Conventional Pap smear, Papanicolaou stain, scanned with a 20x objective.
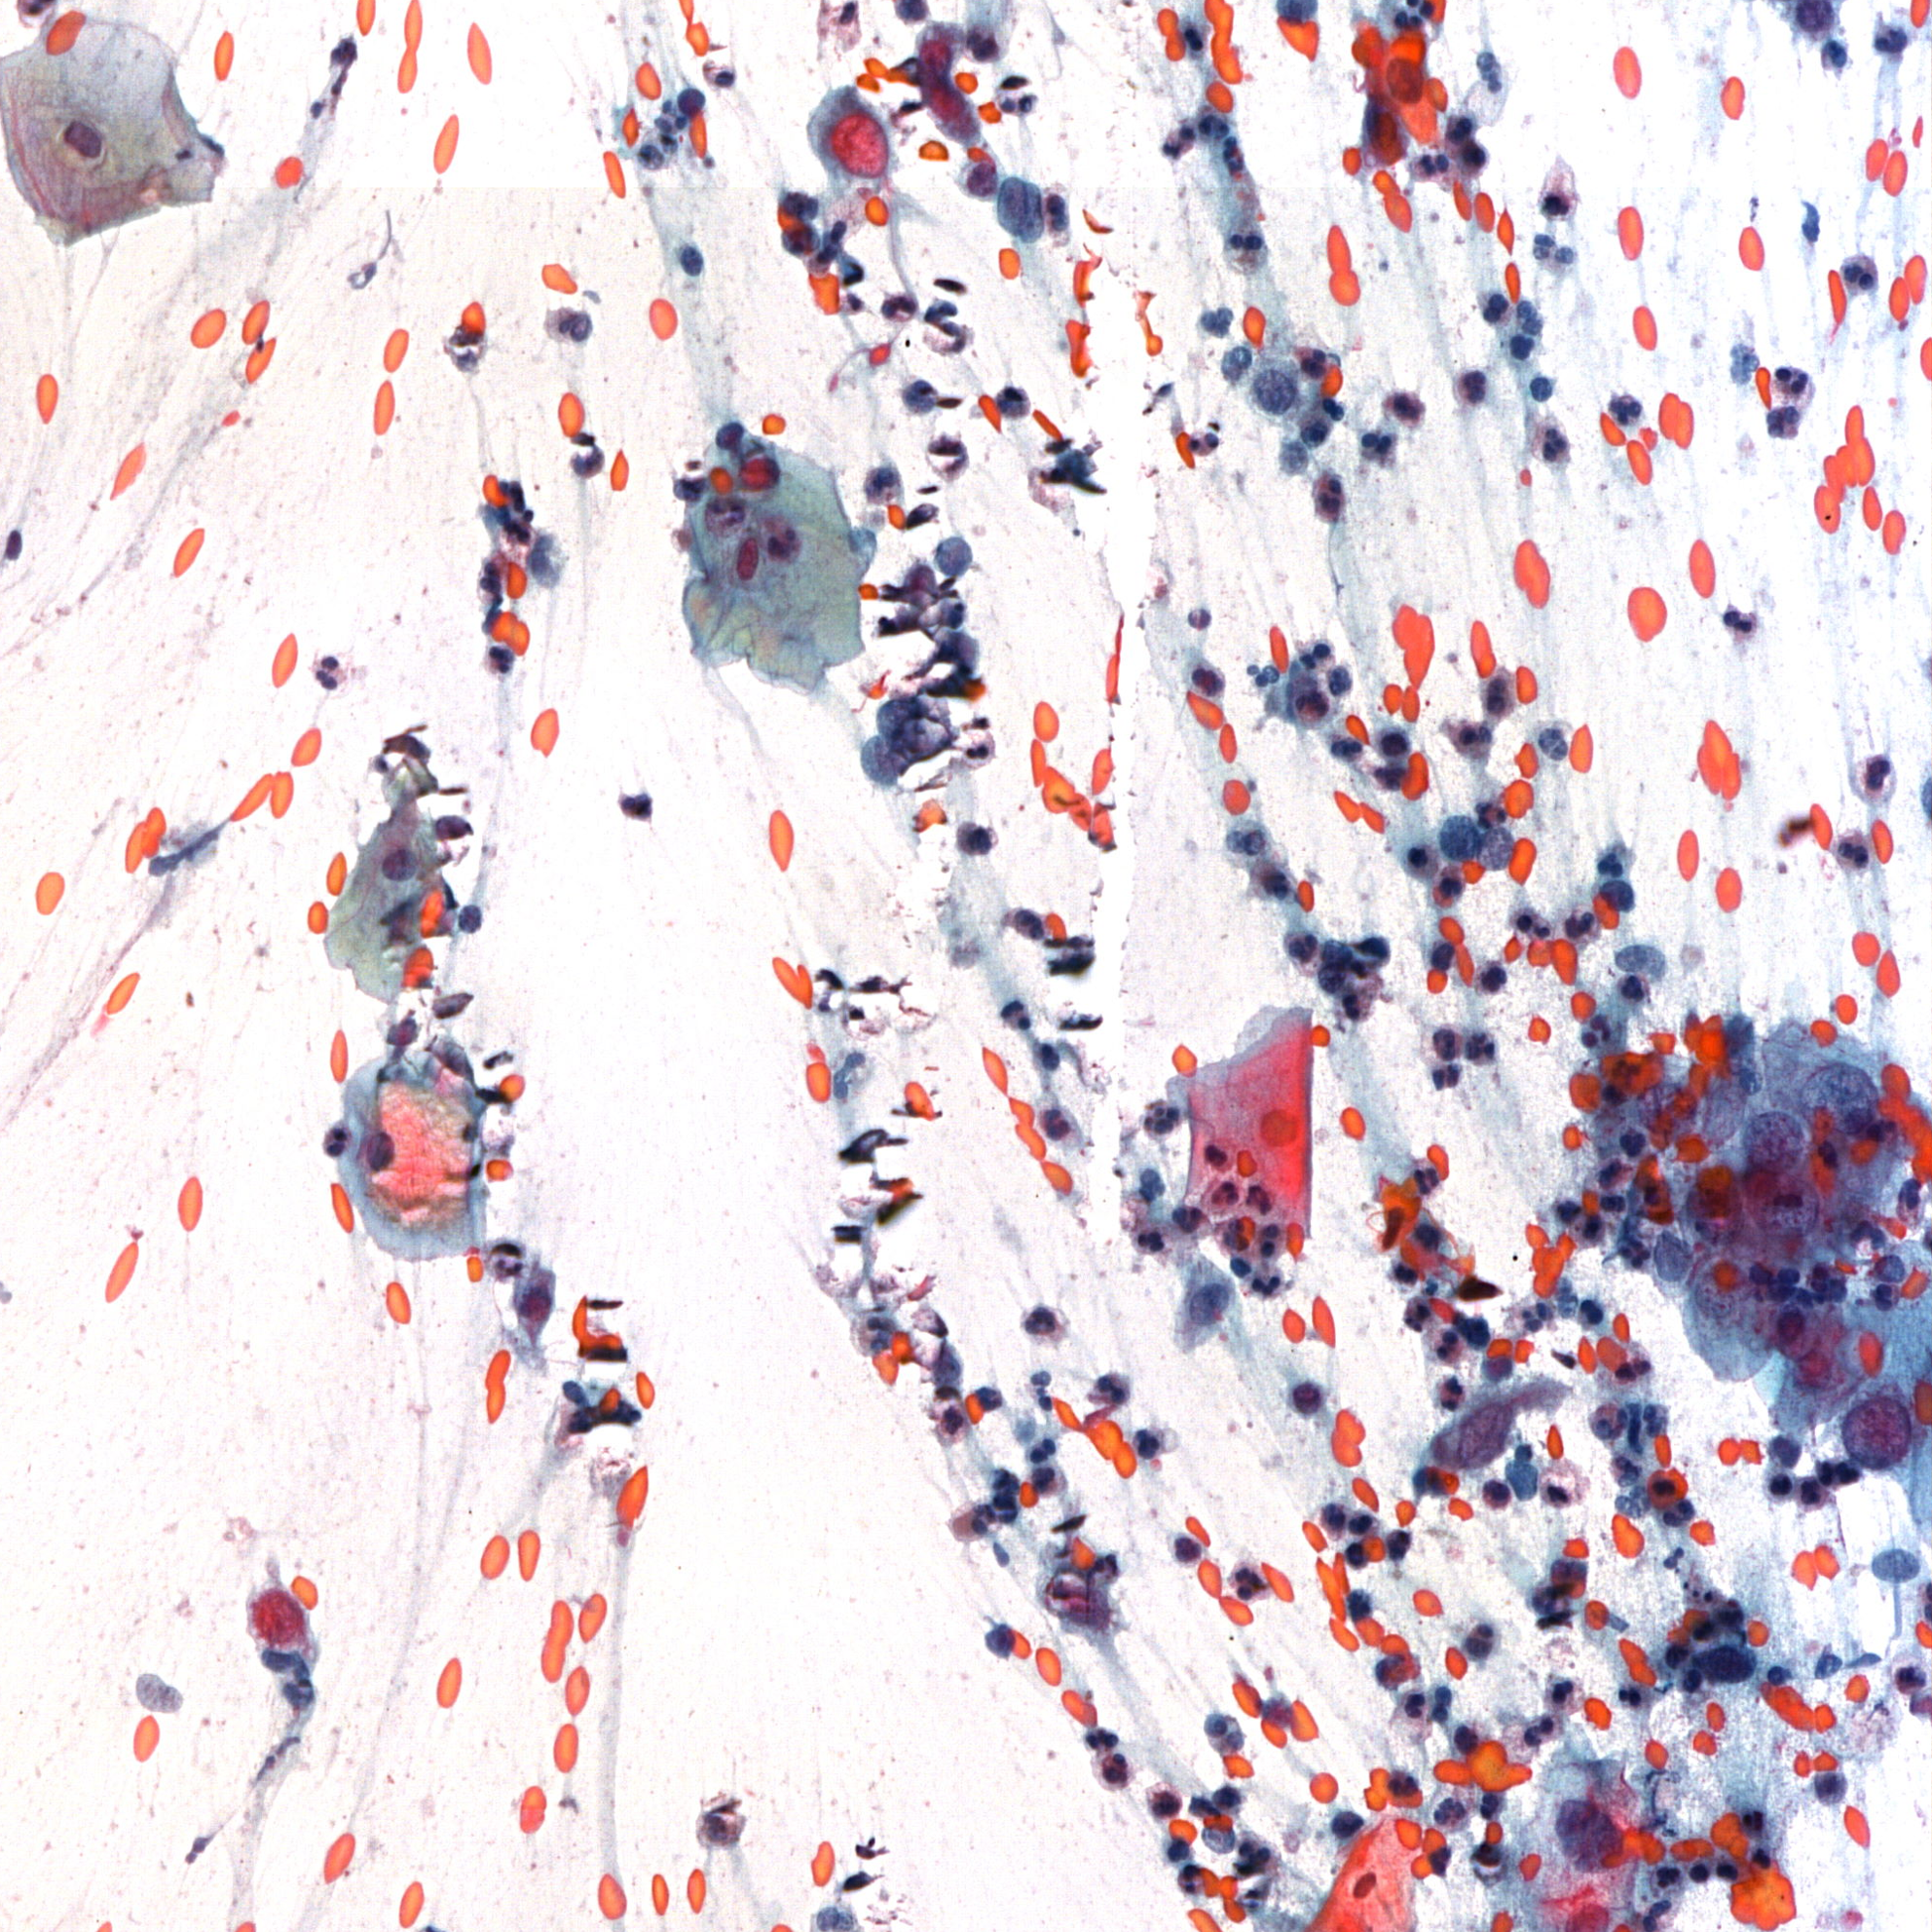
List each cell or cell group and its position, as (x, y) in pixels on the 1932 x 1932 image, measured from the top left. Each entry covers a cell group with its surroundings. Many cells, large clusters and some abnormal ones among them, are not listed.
Epithelial cell abnormality at (1396, 60)
Normal cells (NILM) at (139, 161)
Normal cells (NILM) at (418, 864)
Normal cells (NILM) at (1255, 1143)
Epithelial cell abnormality at (414, 1153)
Epithelial cell abnormality at (1493, 1415)
Epithelial cell abnormality at (1906, 1441)